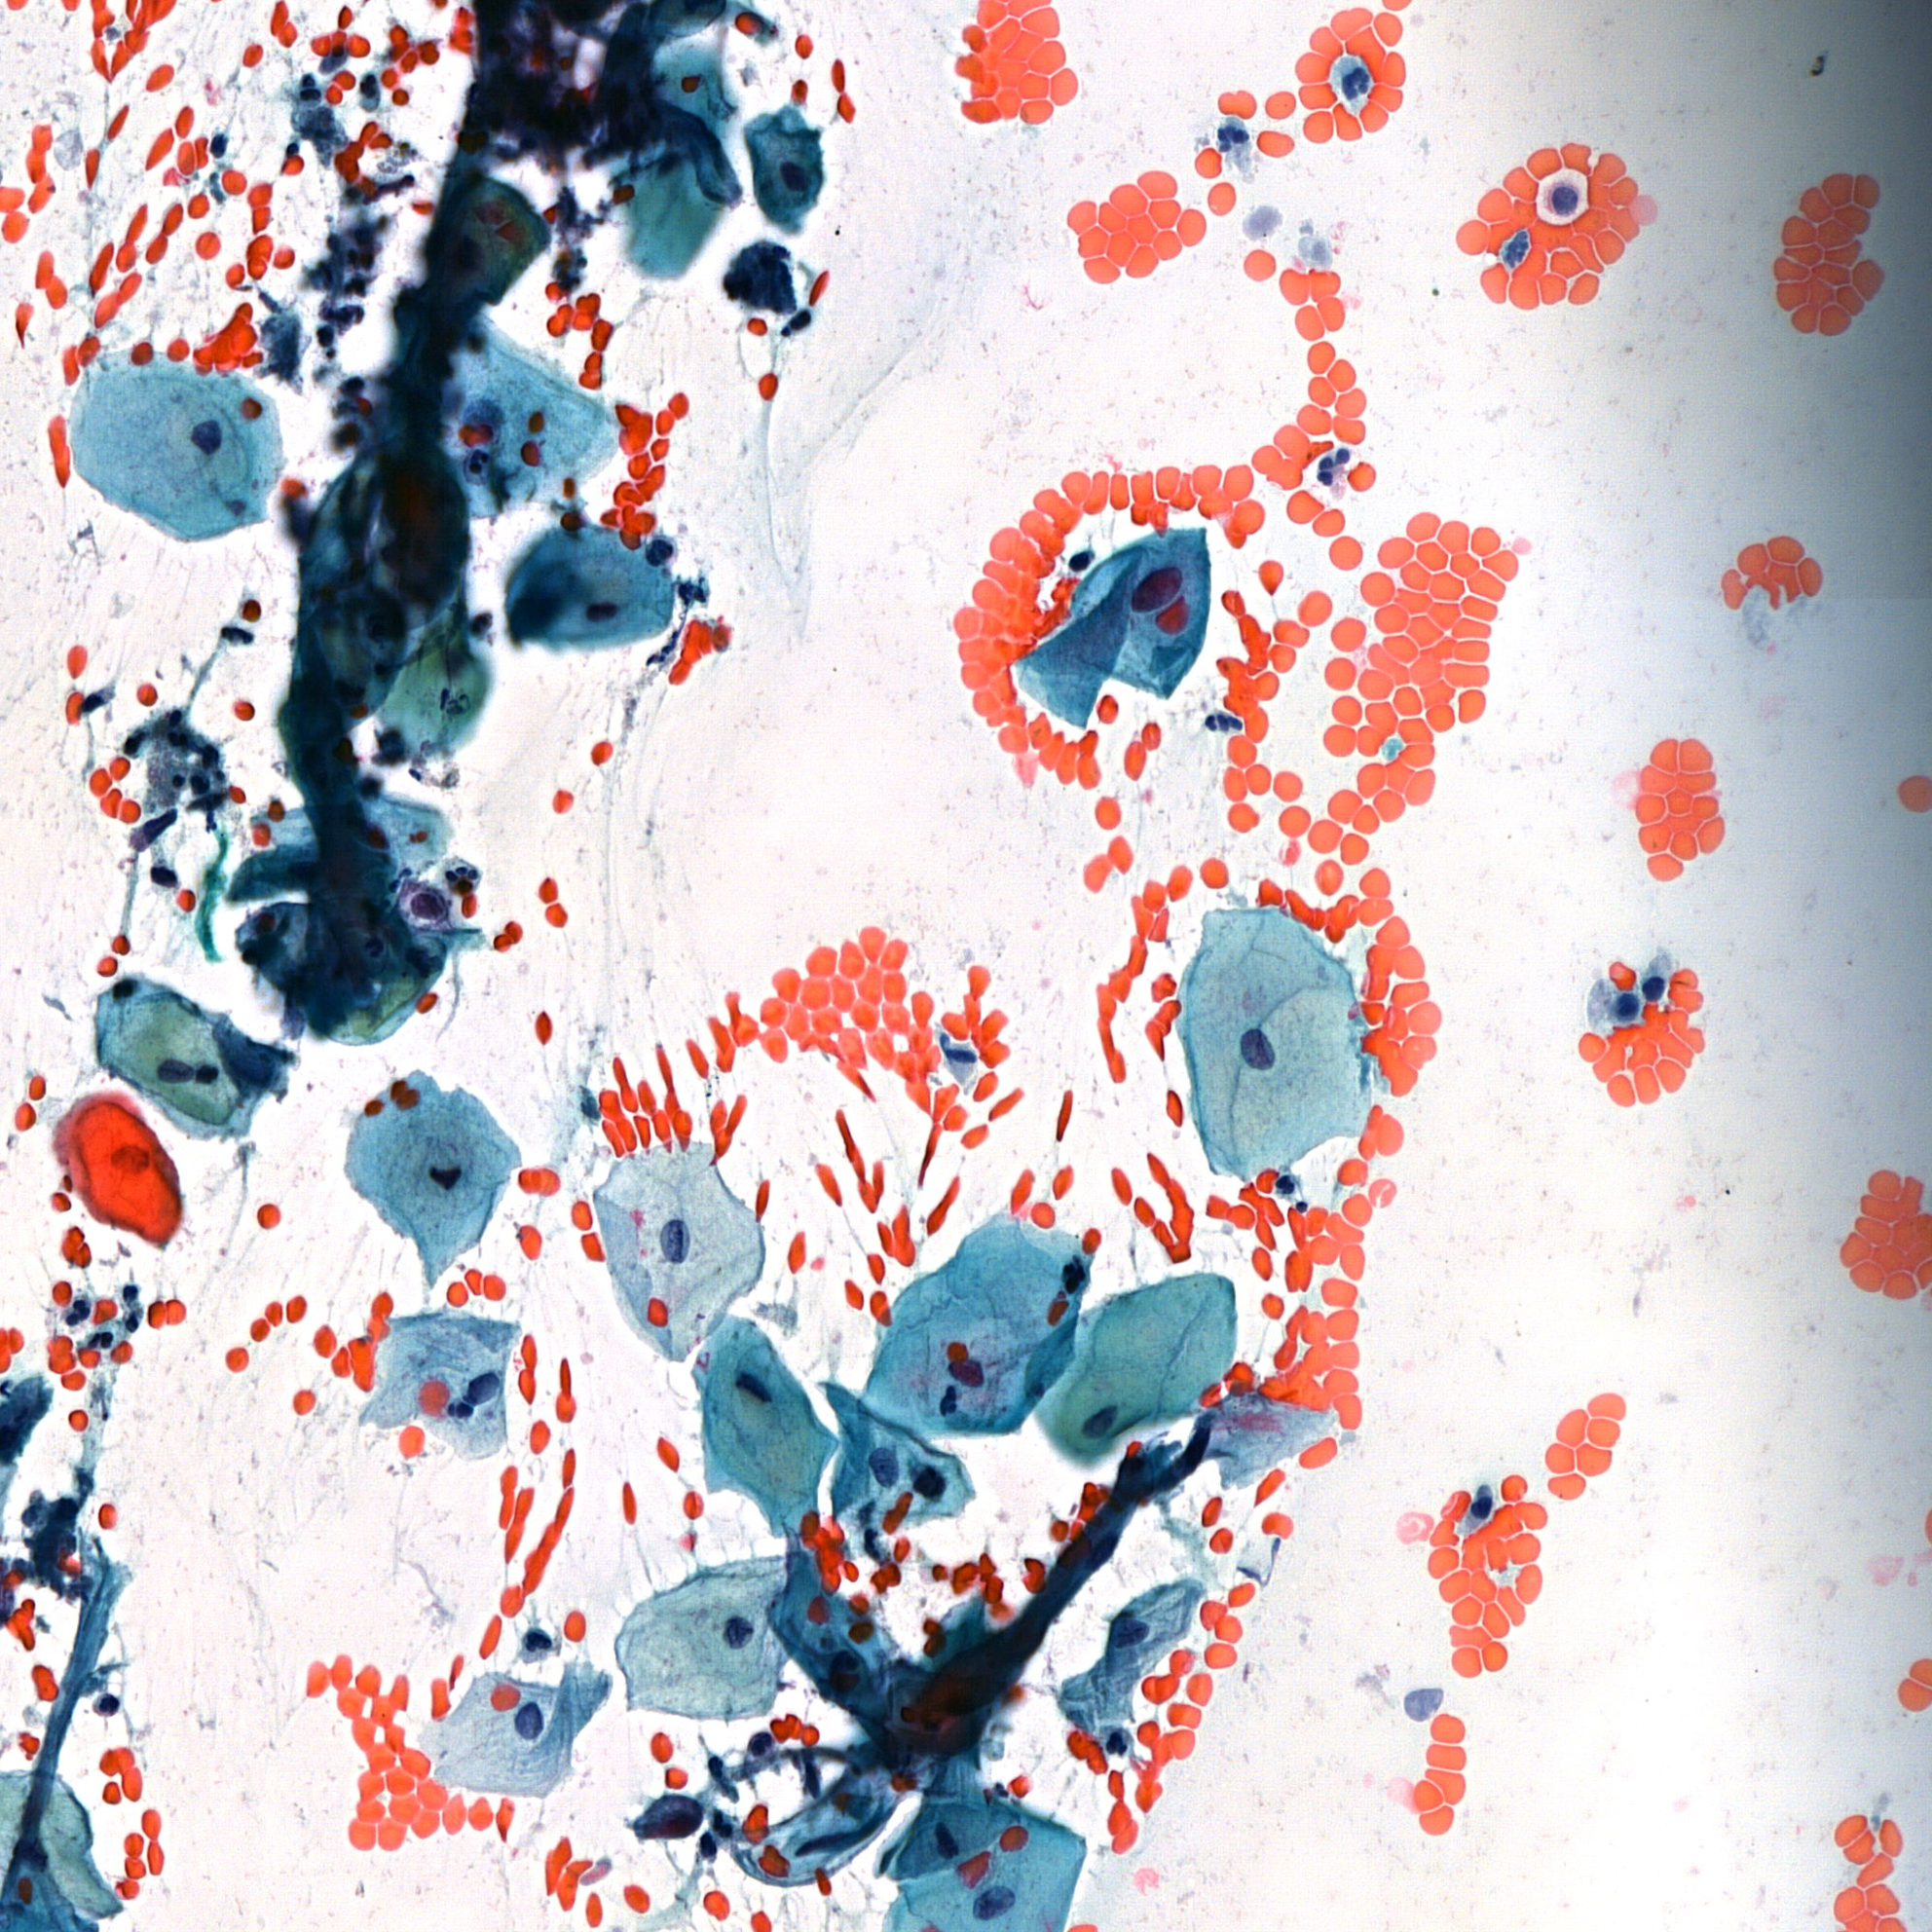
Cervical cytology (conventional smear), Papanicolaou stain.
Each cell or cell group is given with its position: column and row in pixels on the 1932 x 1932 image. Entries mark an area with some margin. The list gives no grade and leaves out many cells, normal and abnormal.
Abnormal cells (epithelial cell abnormality): column 1205, row 507
No epithelial abnormality (NILM): column 787, row 167; column 188, row 448; column 594, row 588; column 1316, row 1041; column 424, row 1171; column 679, row 1232; column 448, row 1381; column 765, row 1429